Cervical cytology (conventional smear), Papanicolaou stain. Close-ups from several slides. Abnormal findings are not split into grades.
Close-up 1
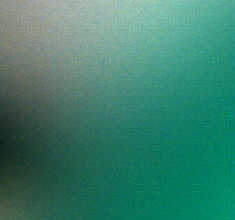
Screening result: not suitable for evaluation
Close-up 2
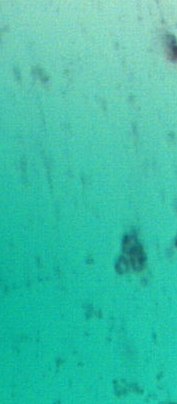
Screening result: not suitable for evaluation
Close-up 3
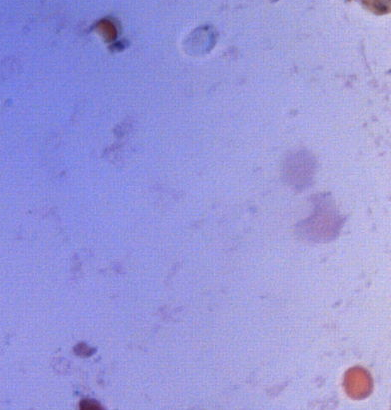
Screening result: not suitable for evaluation
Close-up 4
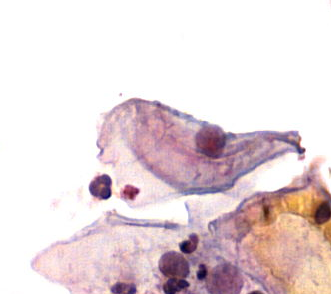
Screening result: normal cells (NILM)